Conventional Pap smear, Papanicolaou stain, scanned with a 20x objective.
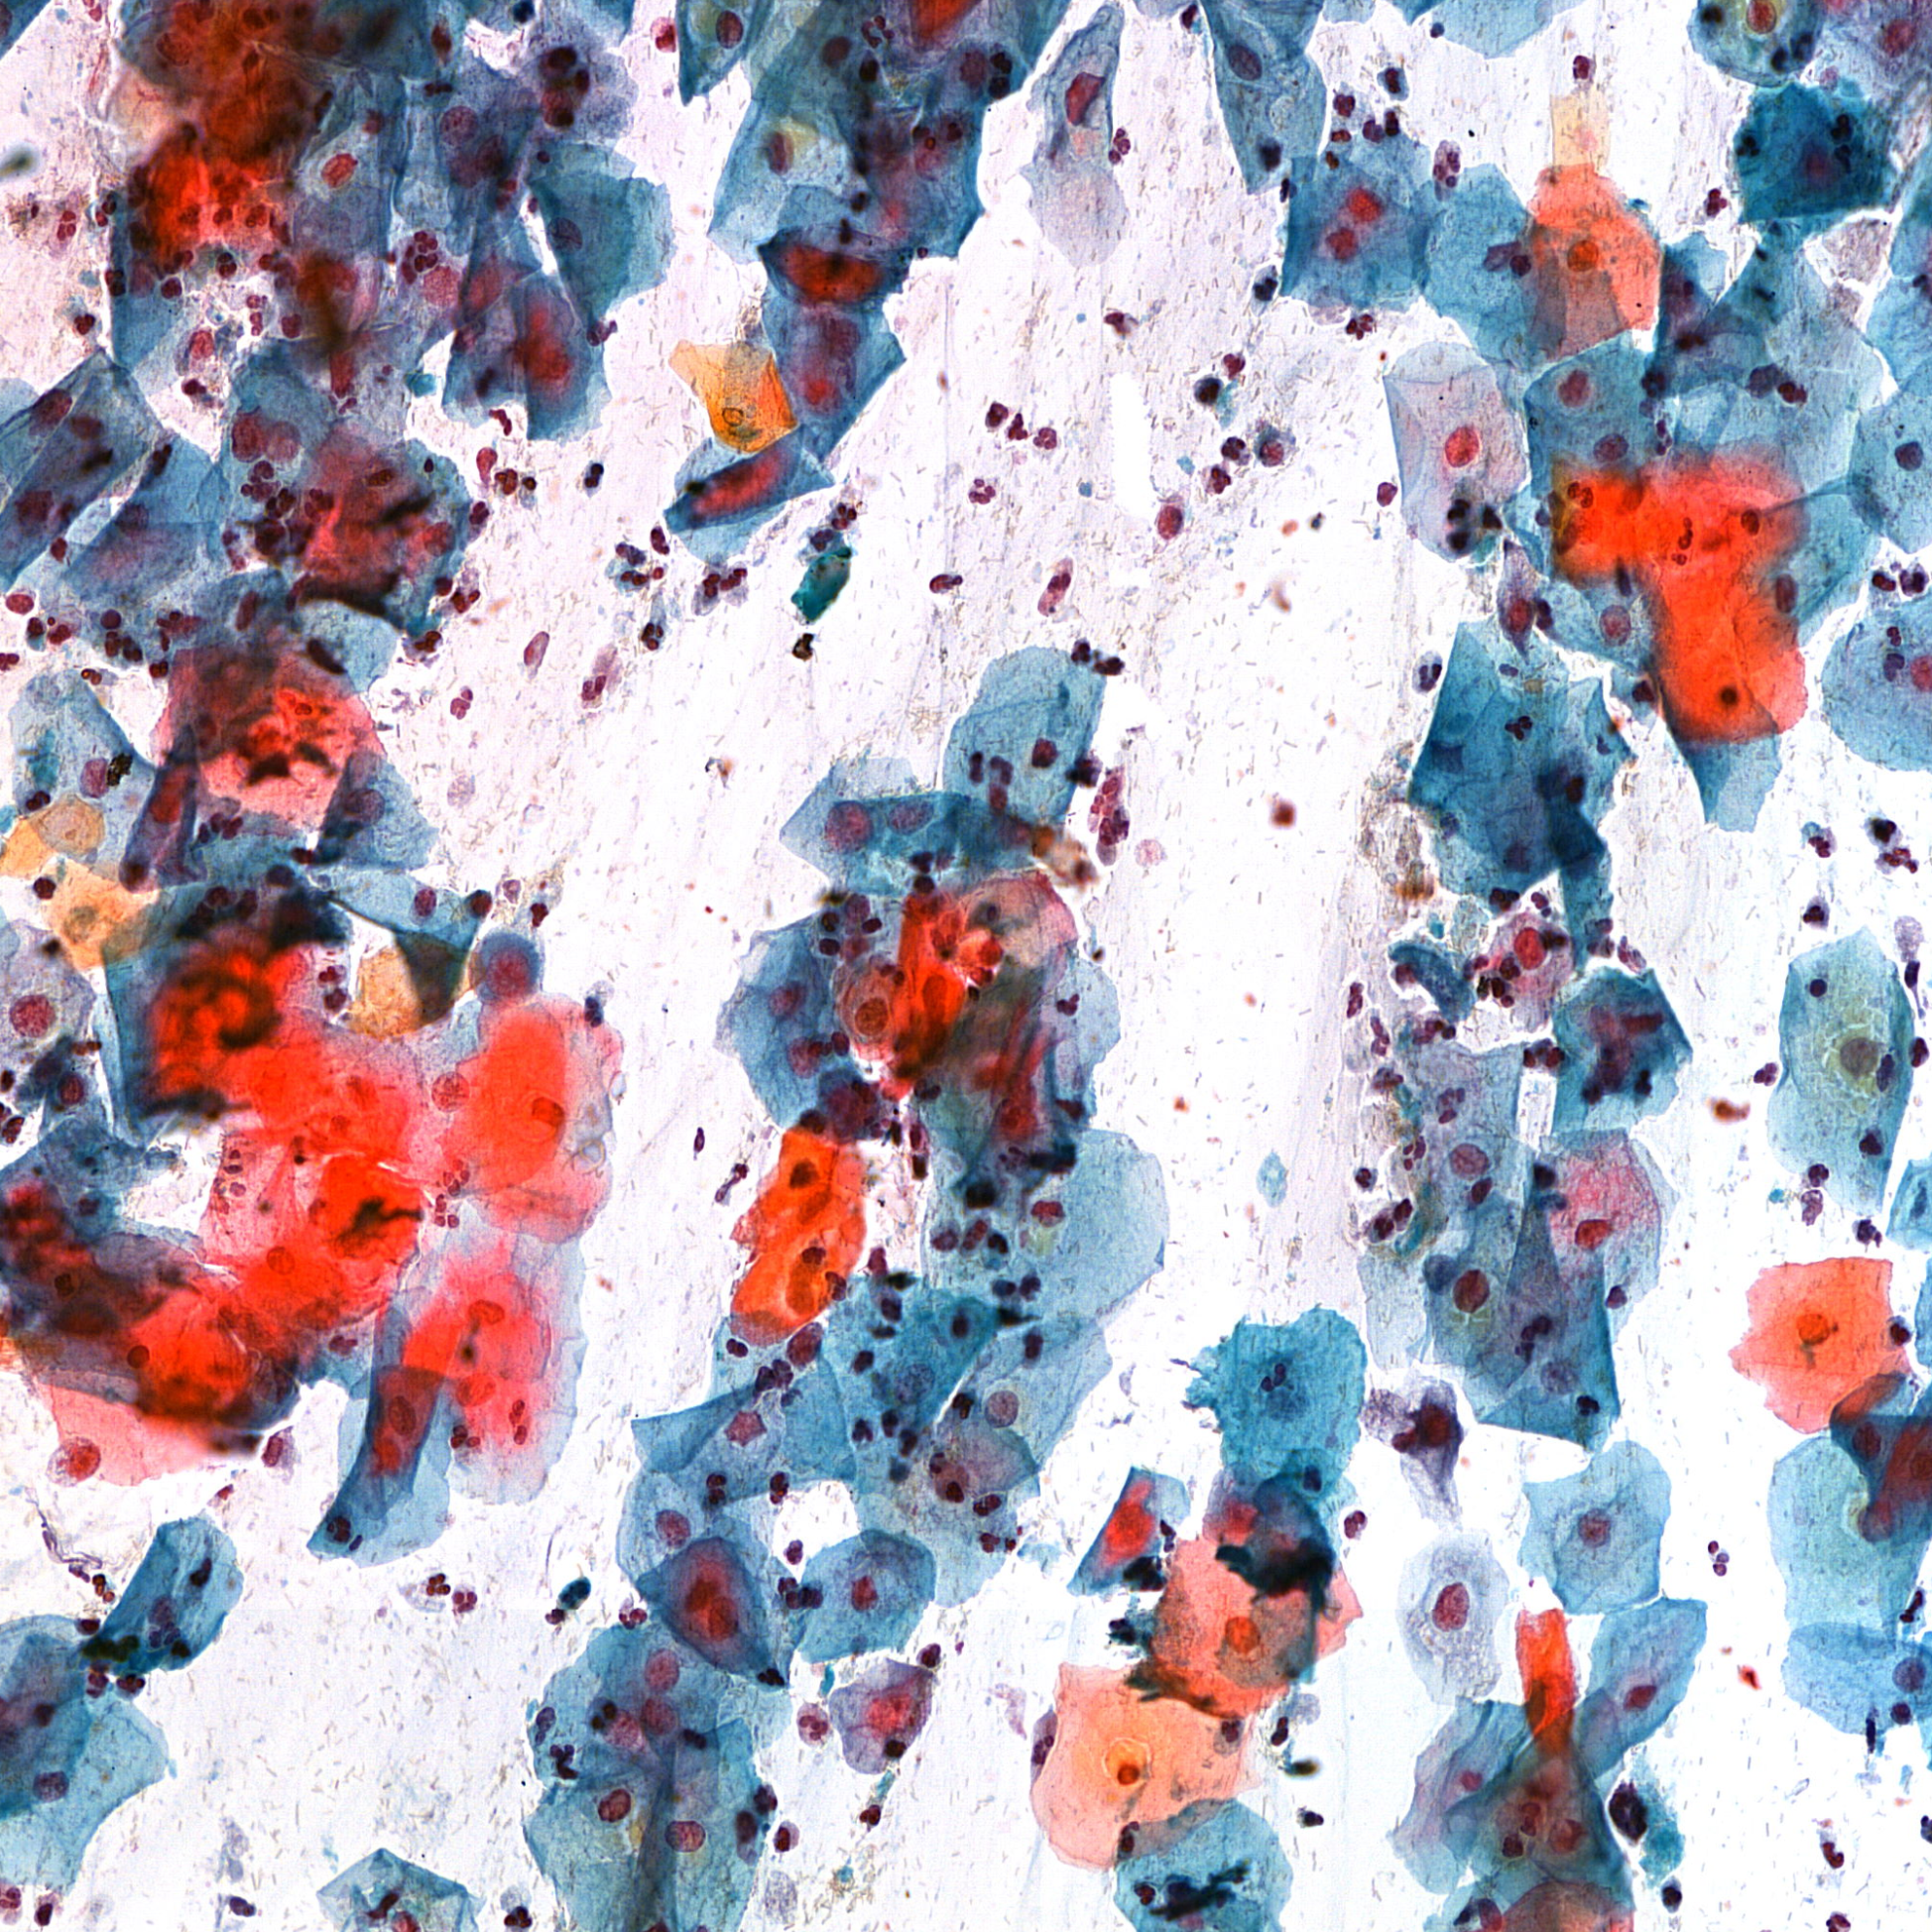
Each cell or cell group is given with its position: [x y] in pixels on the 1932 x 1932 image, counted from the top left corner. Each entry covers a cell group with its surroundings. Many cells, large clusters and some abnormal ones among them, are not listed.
No epithelial abnormality (NILM): [1775 358]; [1886 502]; [1845 1075]; [371 1515]; [170 1598]; [1473 1781]